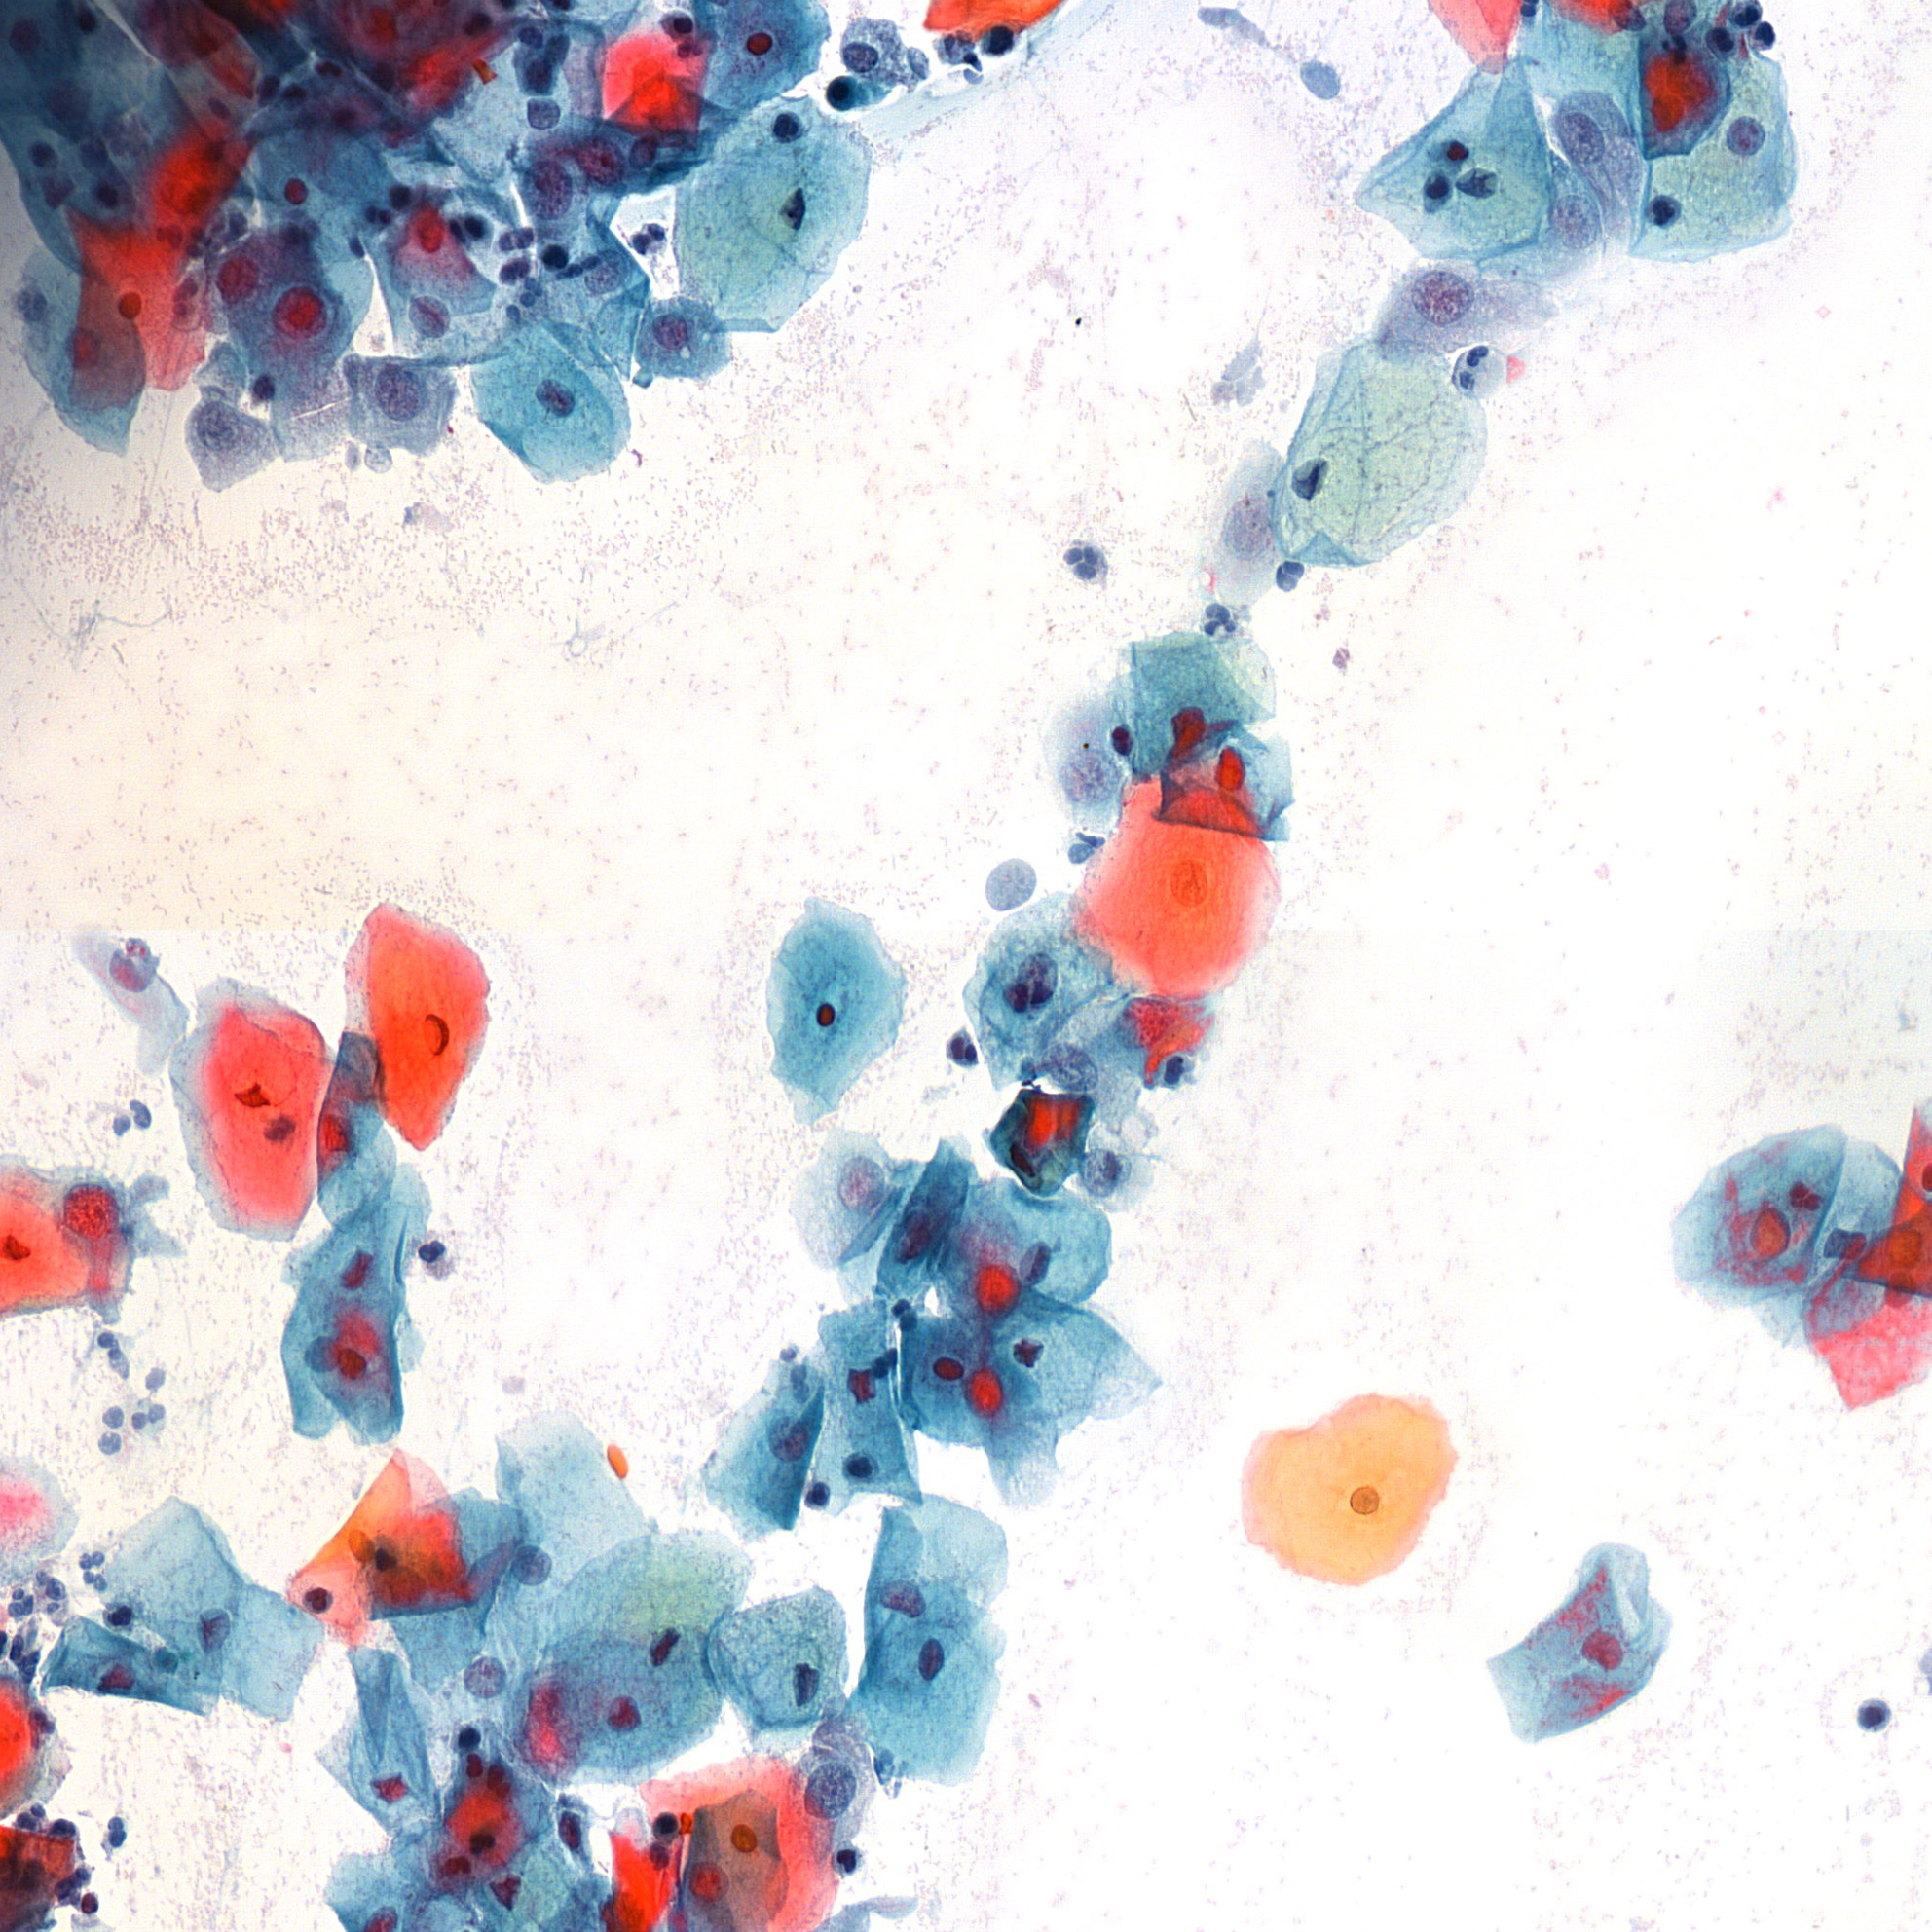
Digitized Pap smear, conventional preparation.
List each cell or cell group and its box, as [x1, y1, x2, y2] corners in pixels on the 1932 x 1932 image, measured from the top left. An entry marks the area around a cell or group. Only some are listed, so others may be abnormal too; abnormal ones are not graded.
- [106, 295, 348, 551]: normal, NILM
- [882, 830, 1200, 1163]: abnormal cells (epithelial cell abnormality)
- [0, 1108, 148, 1424]: abnormal cells (epithelial cell abnormality)
- [1586, 1041, 1931, 1496]: normal, NILM